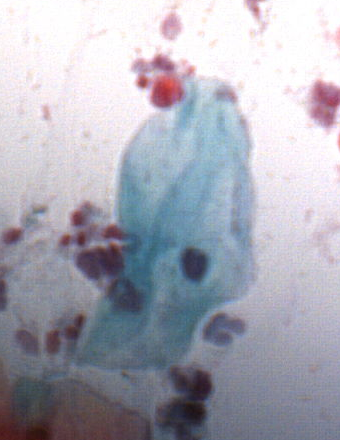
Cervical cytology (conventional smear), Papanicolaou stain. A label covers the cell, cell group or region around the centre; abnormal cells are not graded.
Interpretation: negative for intraepithelial lesion or malignancy (NILM).